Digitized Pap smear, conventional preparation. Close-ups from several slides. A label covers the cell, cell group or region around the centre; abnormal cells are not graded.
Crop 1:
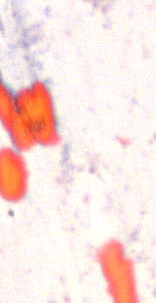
Interpretation: not interpretable.
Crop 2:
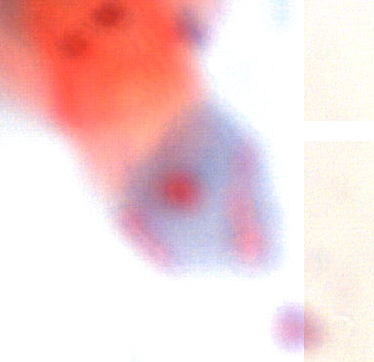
Seen here: not interpretable.